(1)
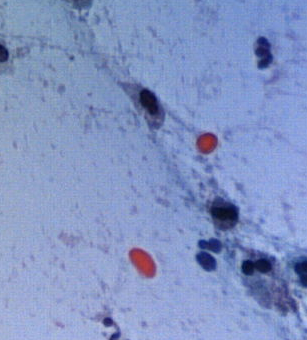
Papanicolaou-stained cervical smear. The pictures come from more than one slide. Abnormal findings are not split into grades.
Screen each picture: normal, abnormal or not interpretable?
Interpretation: unsuitable for assessment.
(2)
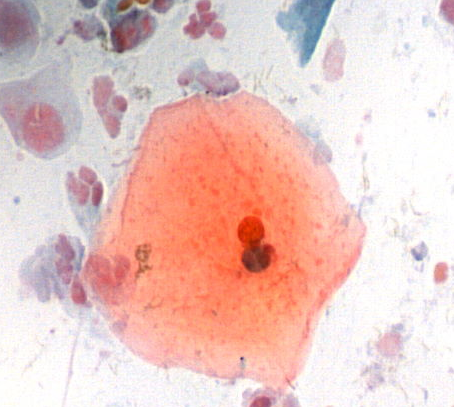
Read as negative for intraepithelial lesion or malignancy (NILM).
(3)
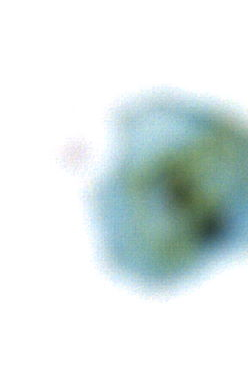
Classified as unsuitable for assessment.
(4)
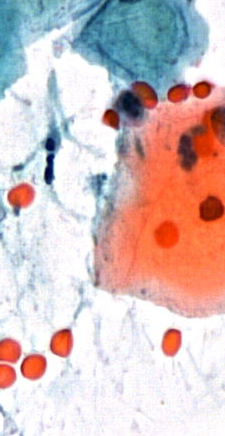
Read as negative for intraepithelial lesion or malignancy (NILM).
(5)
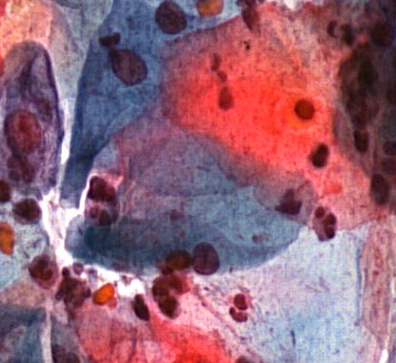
Read as negative for intraepithelial lesion or malignancy (NILM).
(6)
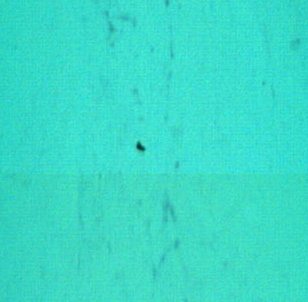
Interpretation: unsuitable for assessment.
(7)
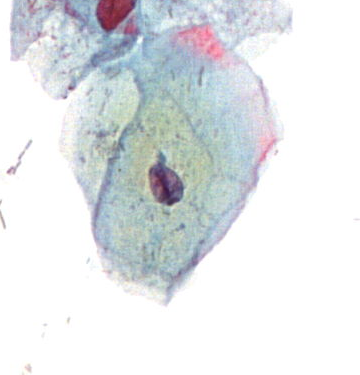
Read as epithelial cell abnormality.
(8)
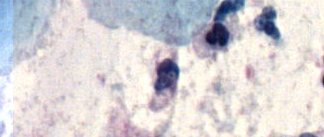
Interpretation: unsuitable for assessment.